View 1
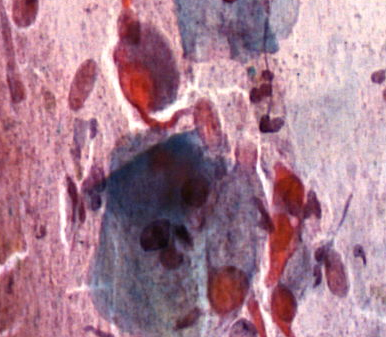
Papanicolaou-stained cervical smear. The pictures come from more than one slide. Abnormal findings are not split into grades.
{"screening_result": "normal cells (NILM)"}
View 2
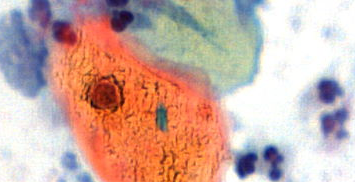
{"screening_result": "not interpretable"}
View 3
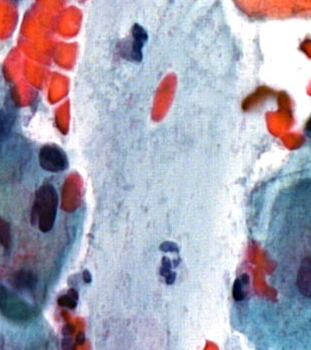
{"screening_result": "normal cells (NILM)"}
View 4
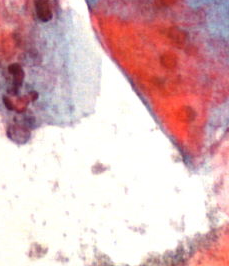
{"screening_result": "normal cells (NILM)"}